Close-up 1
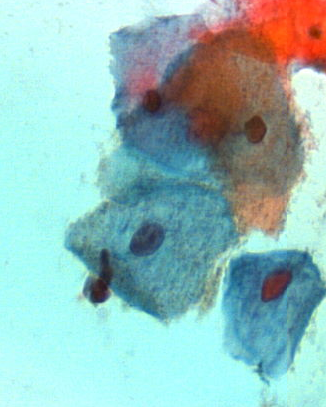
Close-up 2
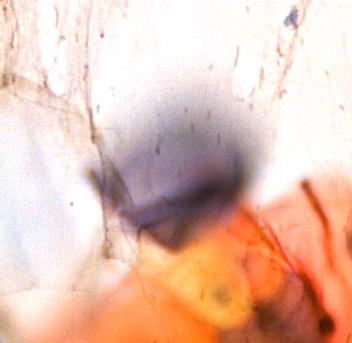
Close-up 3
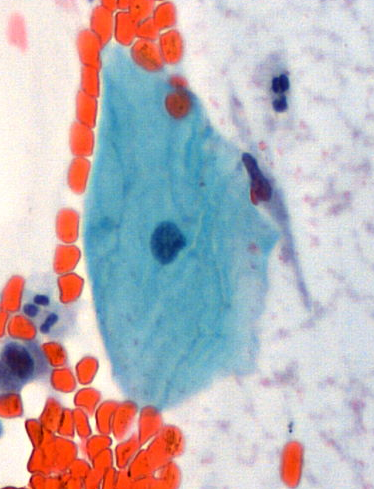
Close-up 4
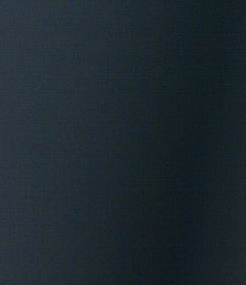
Digitized Pap smear, conventional preparation.
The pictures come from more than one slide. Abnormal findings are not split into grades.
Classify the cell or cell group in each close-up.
Close-up 1: normal cells (NILM)
Close-up 2: not interpretable
Close-up 3: normal cells (NILM)
Close-up 4: not interpretable